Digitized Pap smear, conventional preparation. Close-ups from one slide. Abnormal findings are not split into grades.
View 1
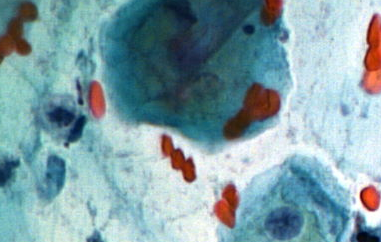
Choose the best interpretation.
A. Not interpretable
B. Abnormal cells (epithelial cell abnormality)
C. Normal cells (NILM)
C. Normal cells (NILM)
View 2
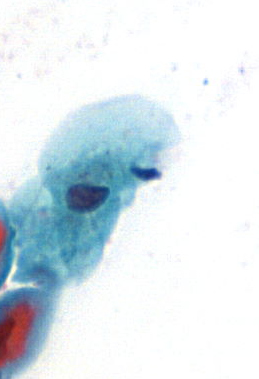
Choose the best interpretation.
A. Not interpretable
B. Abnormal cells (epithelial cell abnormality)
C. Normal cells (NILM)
C. Normal cells (NILM)